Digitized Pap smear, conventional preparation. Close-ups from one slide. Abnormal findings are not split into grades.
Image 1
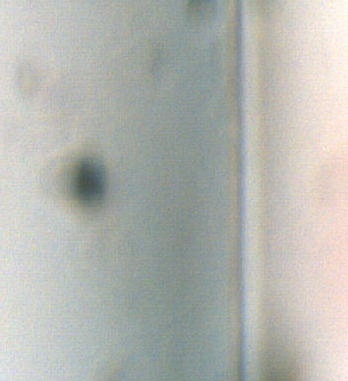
Interpretation: not interpretable.
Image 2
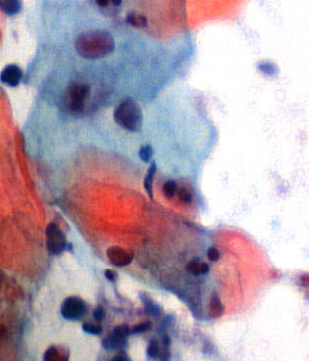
Not interpretable.
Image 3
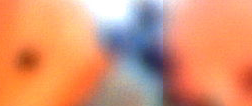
Seen here: not interpretable.
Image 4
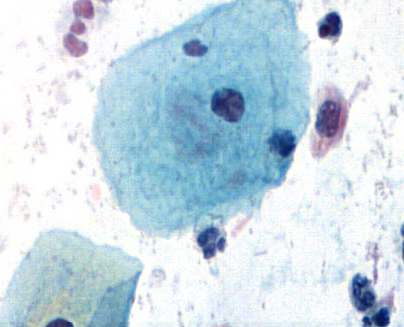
Normal cells (NILM).